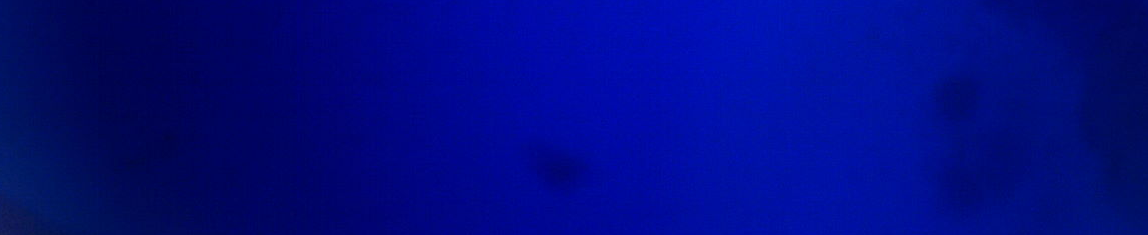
Cervical cytology (conventional smear), Papanicolaou stain.
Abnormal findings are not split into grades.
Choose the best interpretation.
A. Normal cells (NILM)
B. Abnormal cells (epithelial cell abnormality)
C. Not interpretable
C. Not interpretable